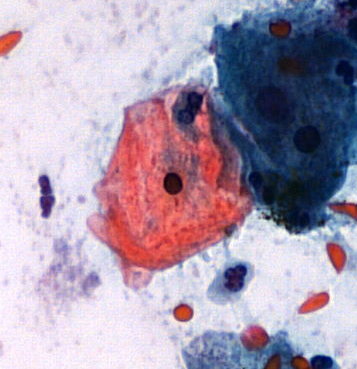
Digitized Pap smear, conventional preparation.
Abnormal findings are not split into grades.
No epithelial abnormality (NILM).